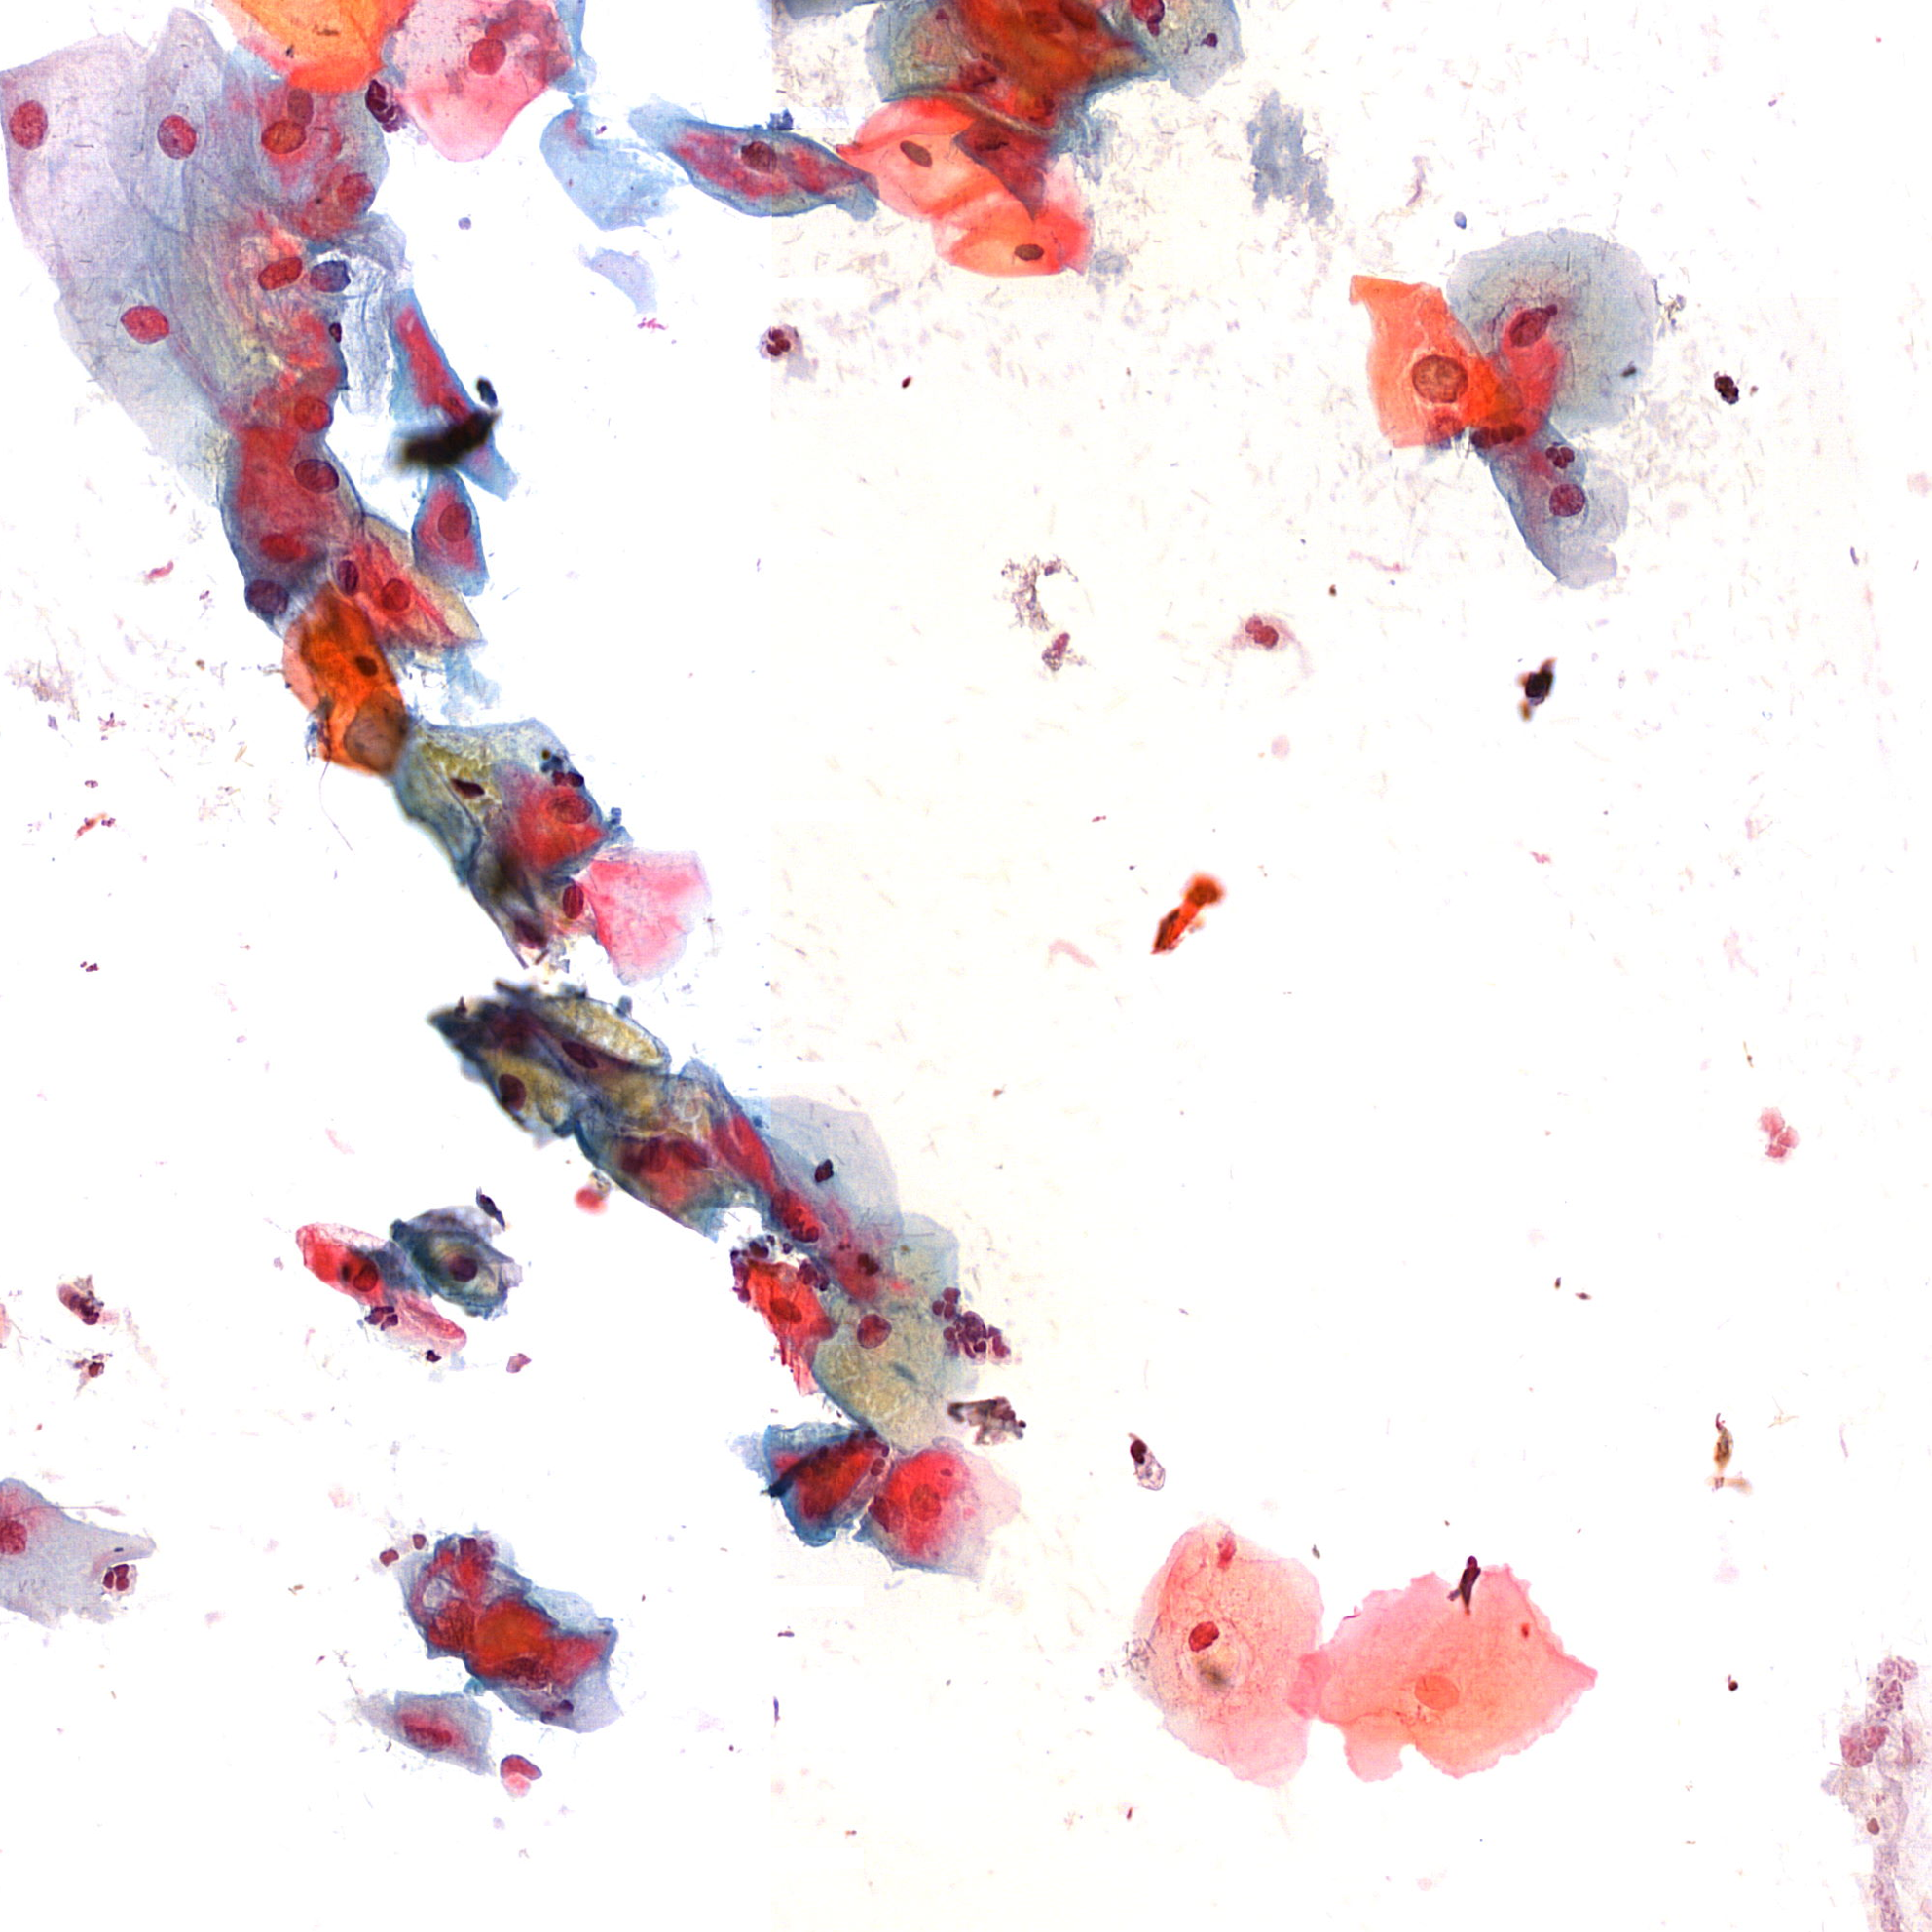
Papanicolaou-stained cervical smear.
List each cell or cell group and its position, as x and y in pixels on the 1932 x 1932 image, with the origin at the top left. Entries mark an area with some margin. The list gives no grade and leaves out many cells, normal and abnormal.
1. Normal cells (NILM): x=926, y=52
2. Normal cells (NILM): x=536, y=55
3. Normal cells (NILM): x=1551, y=326
4. Normal cells (NILM): x=466, y=446
5. Normal cells (NILM): x=477, y=830